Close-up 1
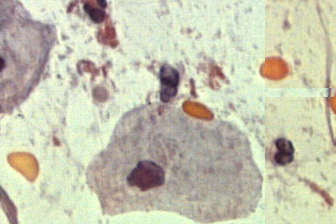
Digitized Pap smear, conventional preparation.
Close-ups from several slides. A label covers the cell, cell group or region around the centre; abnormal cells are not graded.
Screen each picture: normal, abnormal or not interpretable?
Abnormal cells (epithelial cell abnormality).
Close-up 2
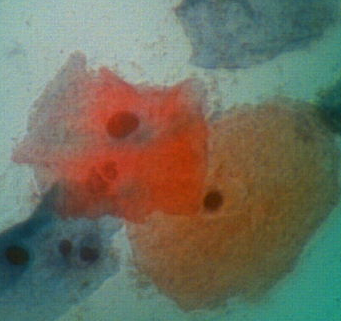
Read as normal cells (NILM).
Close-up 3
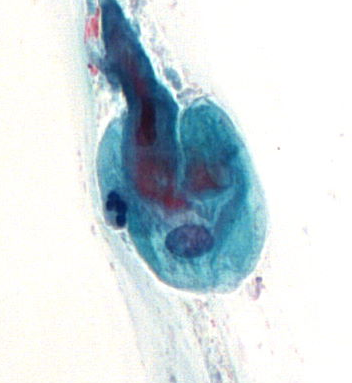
Seen here: abnormal cells (epithelial cell abnormality).
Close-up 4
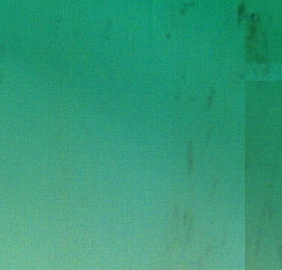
Classified as unsuitable for assessment.
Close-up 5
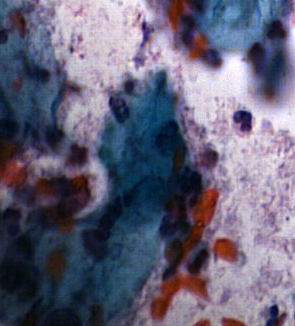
Read as unsuitable for assessment.
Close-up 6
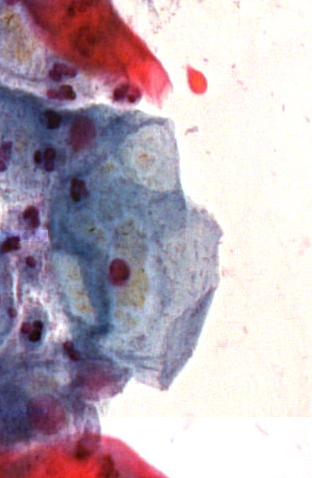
Classified as normal cells (NILM).
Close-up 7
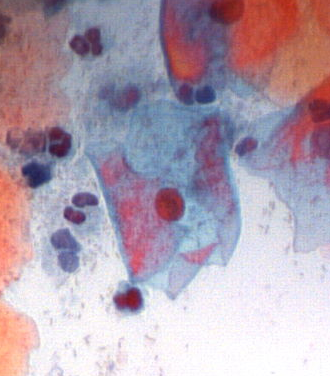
Interpretation: normal cells (NILM).
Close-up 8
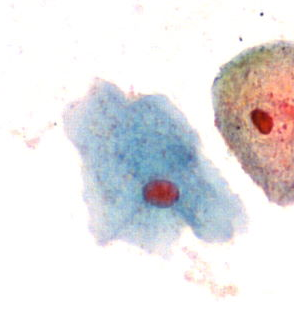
Classified as normal cells (NILM).